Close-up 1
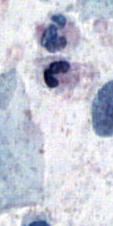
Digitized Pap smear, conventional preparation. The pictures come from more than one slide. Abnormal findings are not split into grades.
Seen here: not interpretable.
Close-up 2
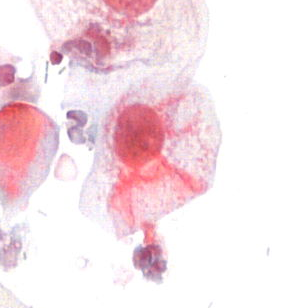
Read as abnormal epithelial cells.